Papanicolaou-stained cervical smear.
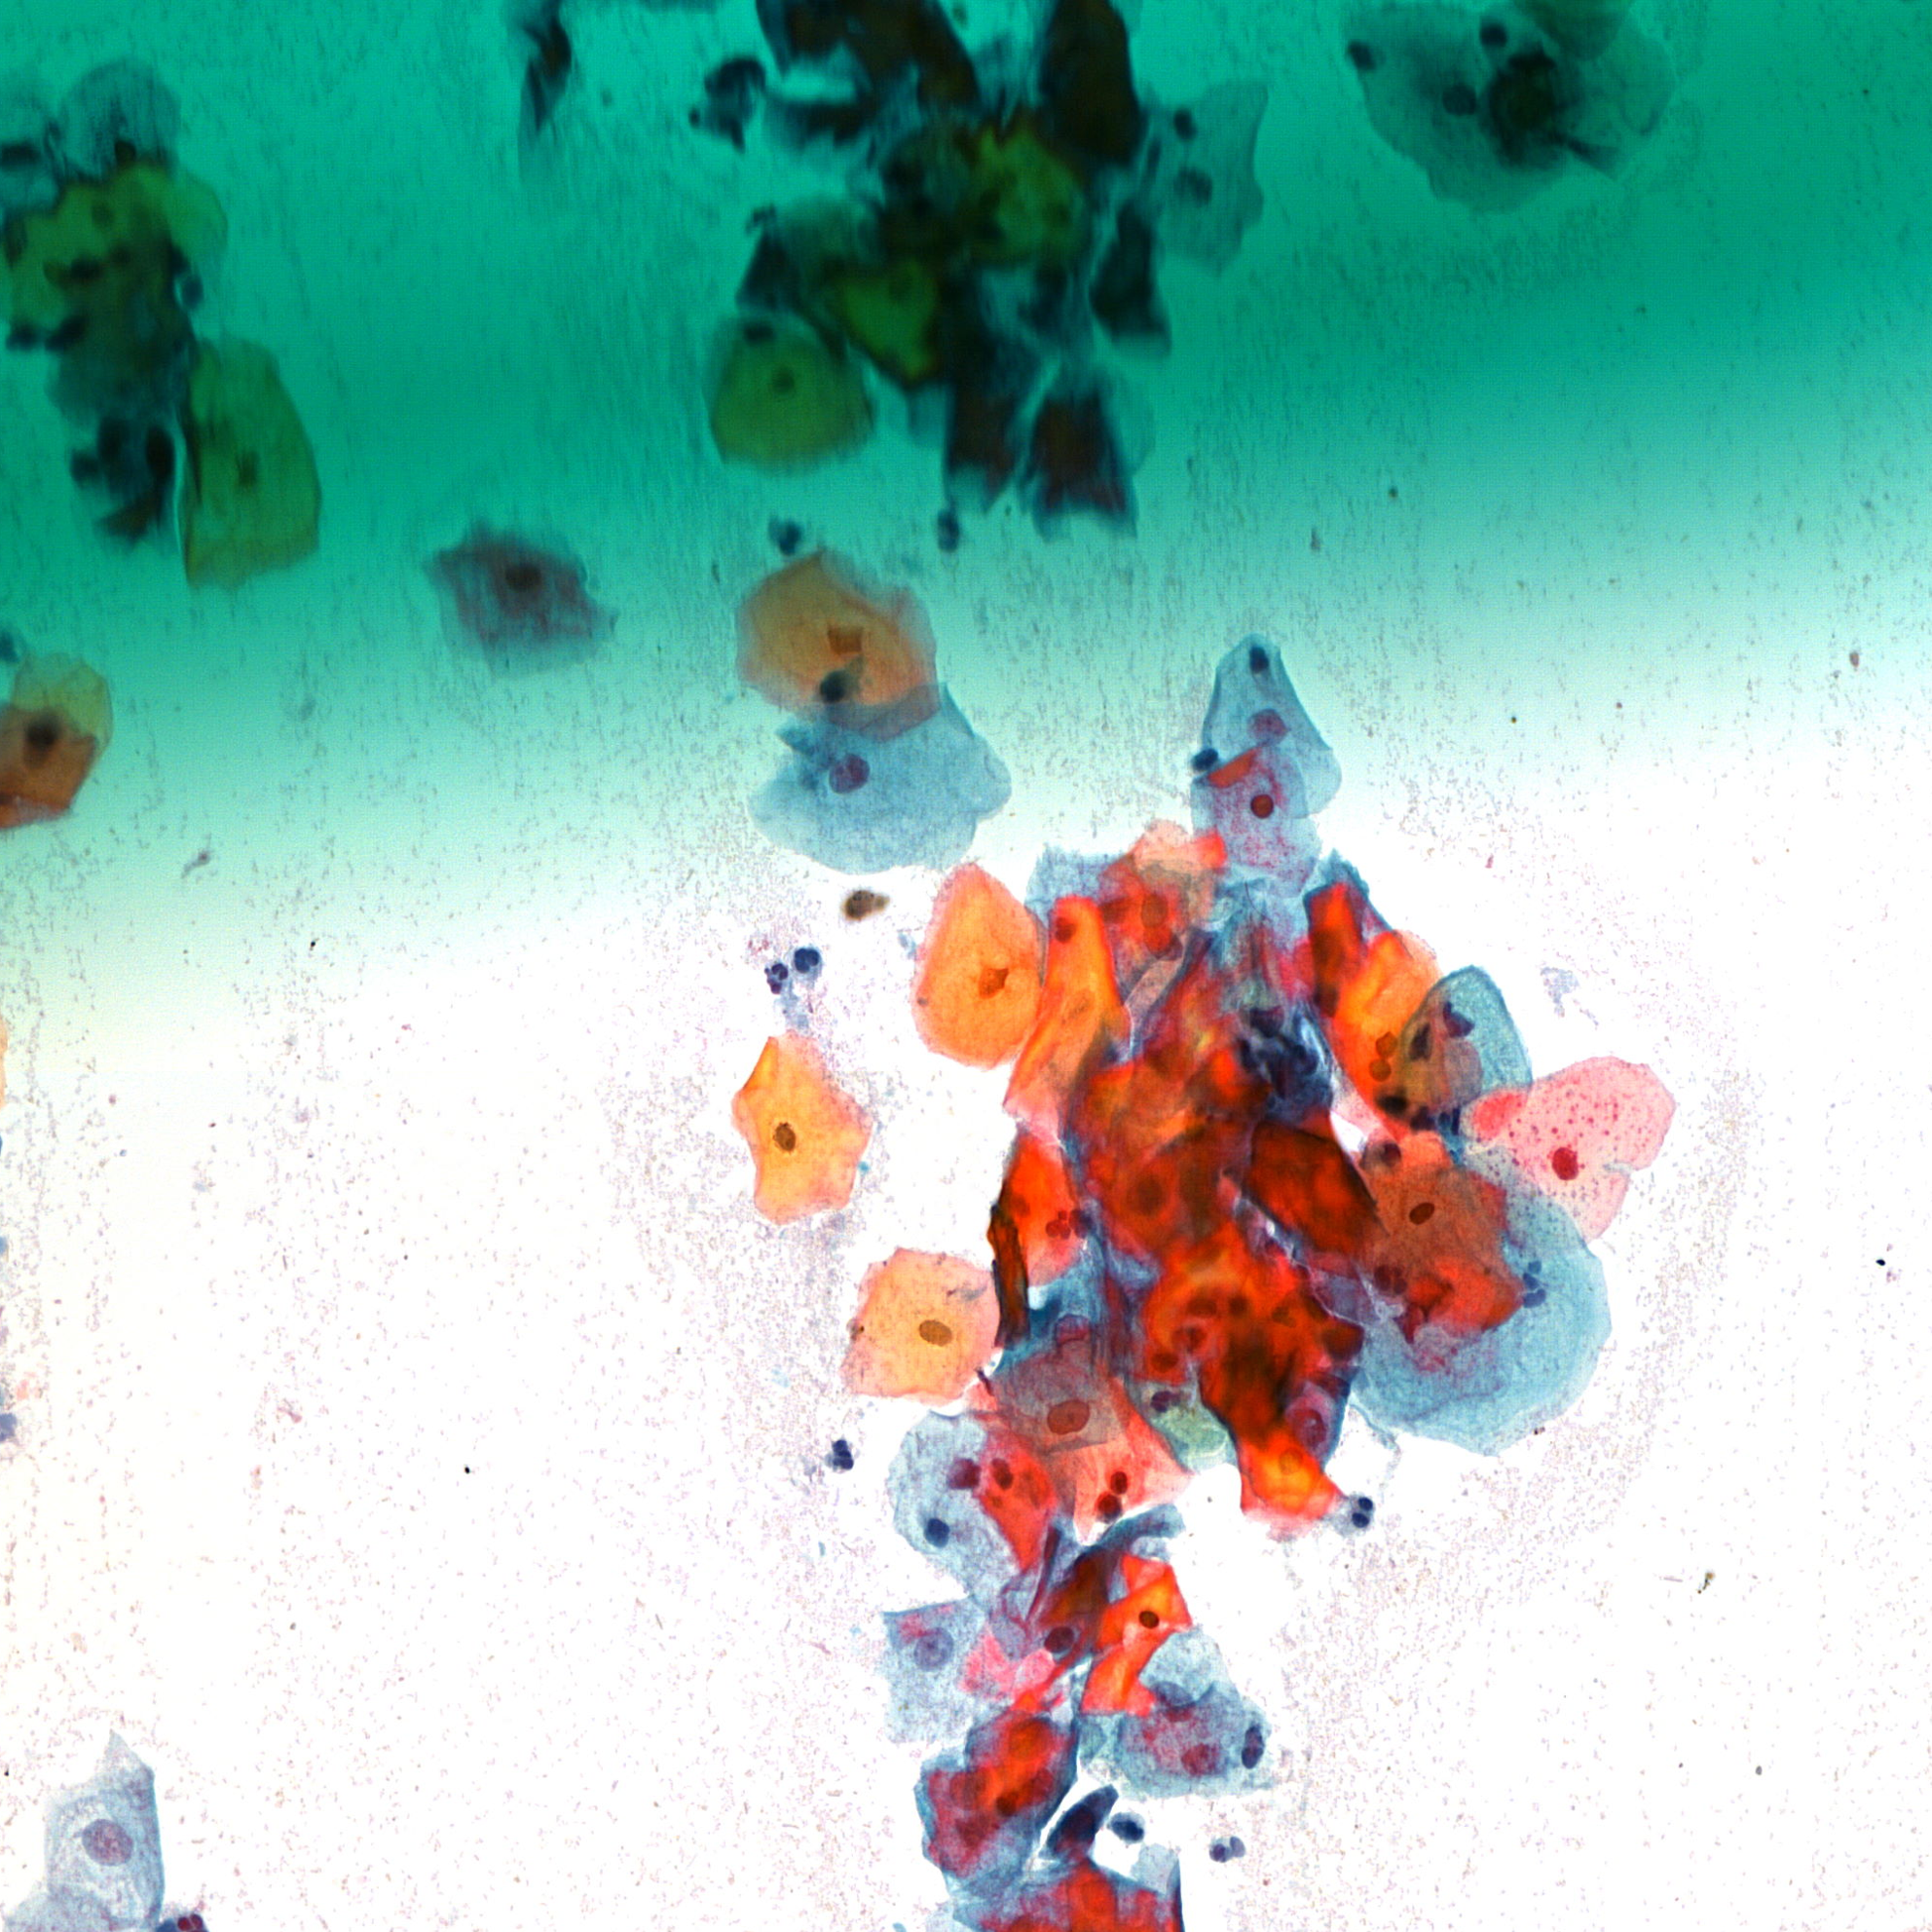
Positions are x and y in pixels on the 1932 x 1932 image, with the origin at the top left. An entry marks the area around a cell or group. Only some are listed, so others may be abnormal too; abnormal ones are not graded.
Normal, NILM at x=1255, y=708
Normal, NILM at x=887, y=777
Normal, NILM at x=1582, y=1117
Normal, NILM at x=803, y=1129
Normal, NILM at x=932, y=1325
Abnormal cells (epithelial cell abnormality) at x=1002, y=1769